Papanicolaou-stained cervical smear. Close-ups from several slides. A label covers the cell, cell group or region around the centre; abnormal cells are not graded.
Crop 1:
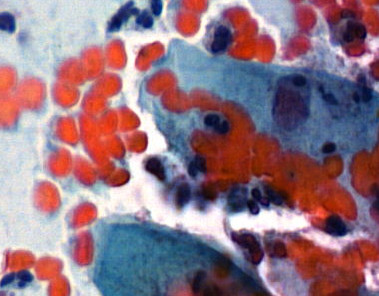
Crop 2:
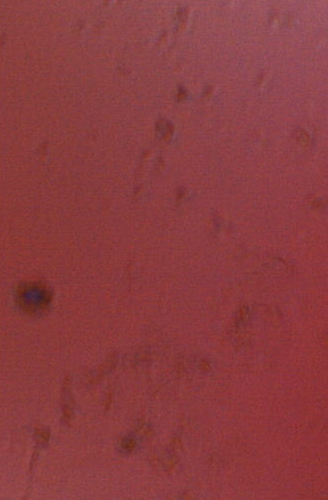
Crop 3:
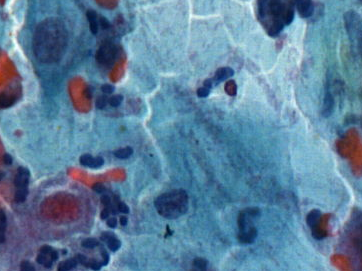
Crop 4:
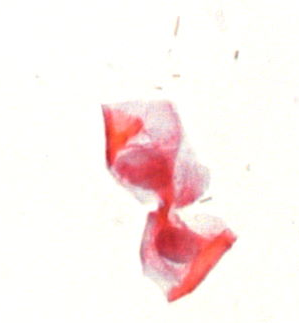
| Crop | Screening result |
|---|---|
| 1 | abnormal cells (epithelial cell abnormality) |
| 2 | unsuitable for assessment |
| 3 | abnormal cells (epithelial cell abnormality) |
| 4 | abnormal cells (epithelial cell abnormality) |